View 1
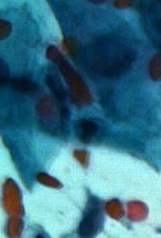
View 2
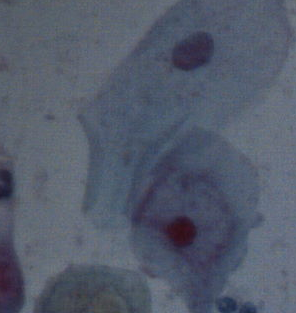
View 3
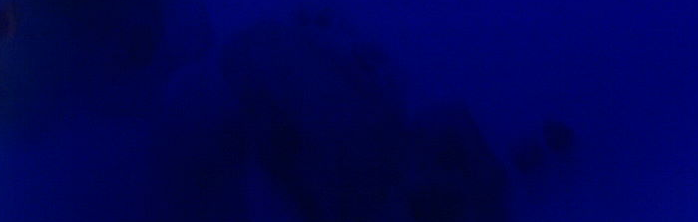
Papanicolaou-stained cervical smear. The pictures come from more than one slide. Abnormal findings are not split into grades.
View 1: abnormal epithelial cells
View 2: no epithelial abnormality (NILM)
View 3: not suitable for evaluation